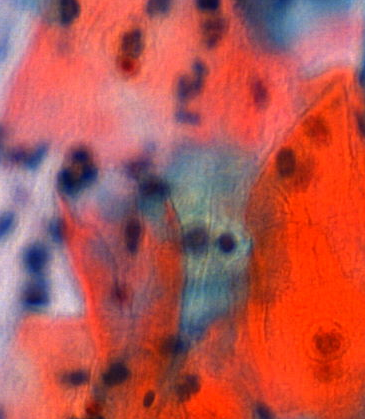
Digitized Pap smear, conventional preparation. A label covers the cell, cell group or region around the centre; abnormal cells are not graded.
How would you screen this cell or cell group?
Interpretation: not interpretable.